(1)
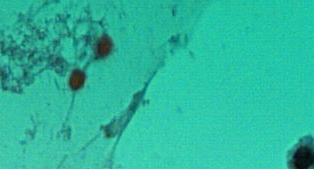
Papanicolaou-stained cervical smear.
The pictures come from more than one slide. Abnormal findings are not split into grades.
Interpretation: not suitable for evaluation.
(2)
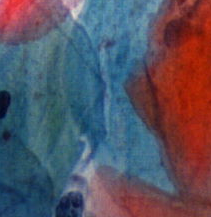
Classified as not suitable for evaluation.
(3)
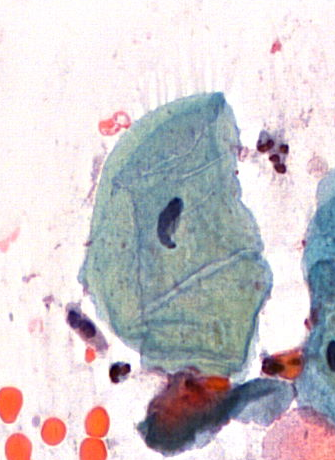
Seen here: normal cells (NILM).
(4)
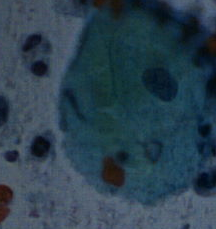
Not suitable for evaluation.
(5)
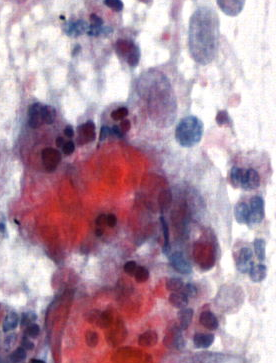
Seen here: abnormal epithelial cells.
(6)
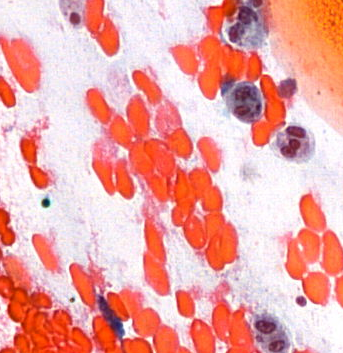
Not suitable for evaluation.